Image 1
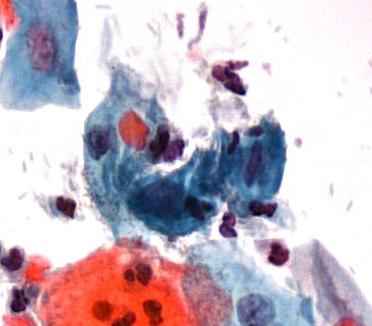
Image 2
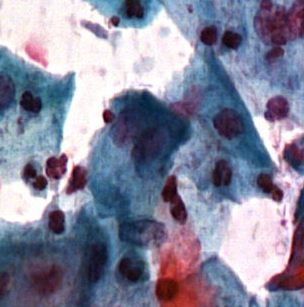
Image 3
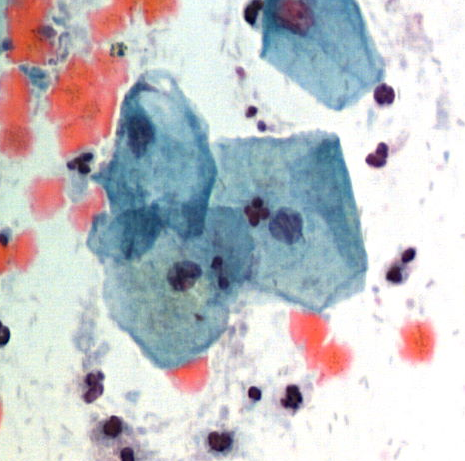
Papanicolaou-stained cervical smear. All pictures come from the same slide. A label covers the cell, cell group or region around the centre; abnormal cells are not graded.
Image 1: epithelial cell abnormality
Image 2: normal cells (NILM)
Image 3: normal cells (NILM)